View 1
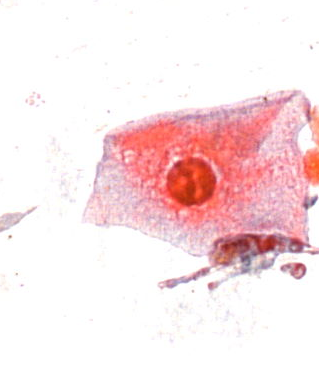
Cervical cytology (conventional smear), Papanicolaou stain.
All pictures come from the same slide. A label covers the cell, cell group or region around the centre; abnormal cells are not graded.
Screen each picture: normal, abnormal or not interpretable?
Classified as normal, NILM.
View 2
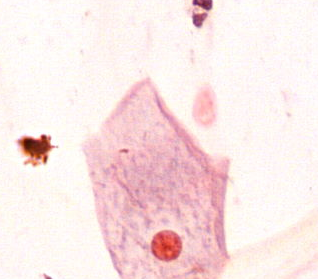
Normal, NILM.
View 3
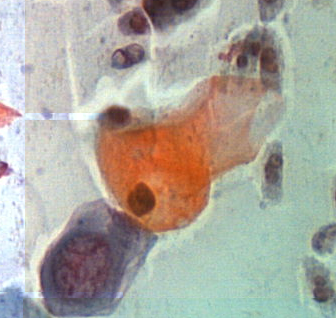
Seen here: abnormal epithelial cells.